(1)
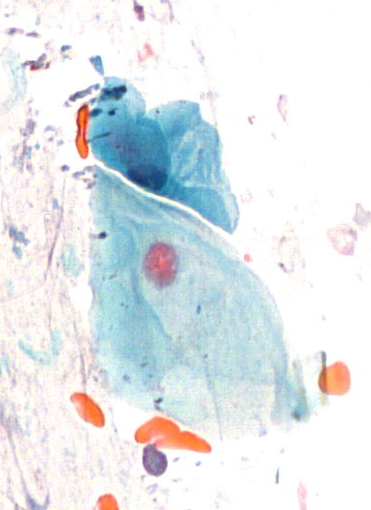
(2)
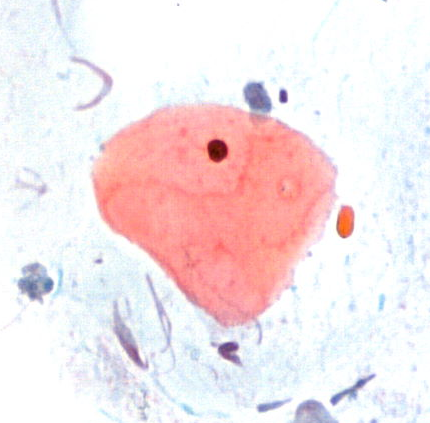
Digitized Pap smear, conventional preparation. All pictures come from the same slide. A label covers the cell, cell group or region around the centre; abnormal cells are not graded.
Image 1: not interpretable
Image 2: negative for intraepithelial lesion or malignancy (NILM)